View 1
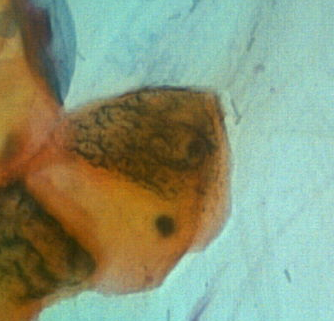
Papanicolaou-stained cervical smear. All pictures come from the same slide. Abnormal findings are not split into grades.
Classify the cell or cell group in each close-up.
No epithelial abnormality (NILM).
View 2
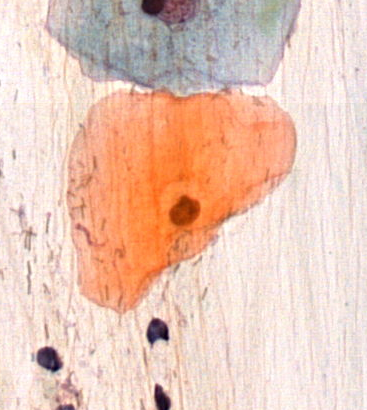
Classified as no epithelial abnormality (NILM).
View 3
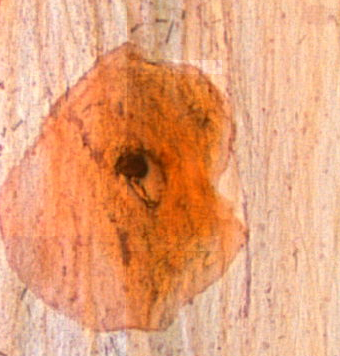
Seen here: no epithelial abnormality (NILM).
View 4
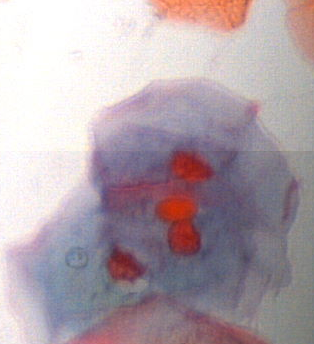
Classified as no epithelial abnormality (NILM).
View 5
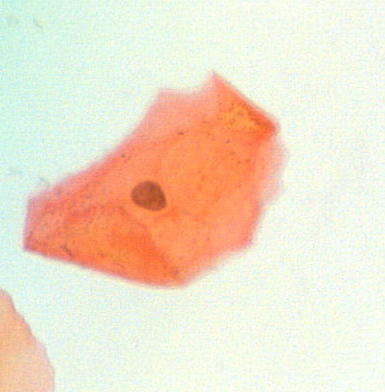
No epithelial abnormality (NILM).
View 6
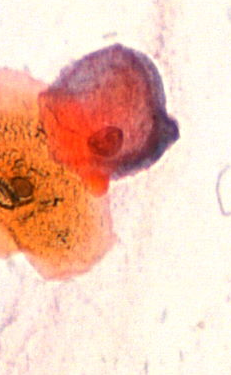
Interpretation: no epithelial abnormality (NILM).